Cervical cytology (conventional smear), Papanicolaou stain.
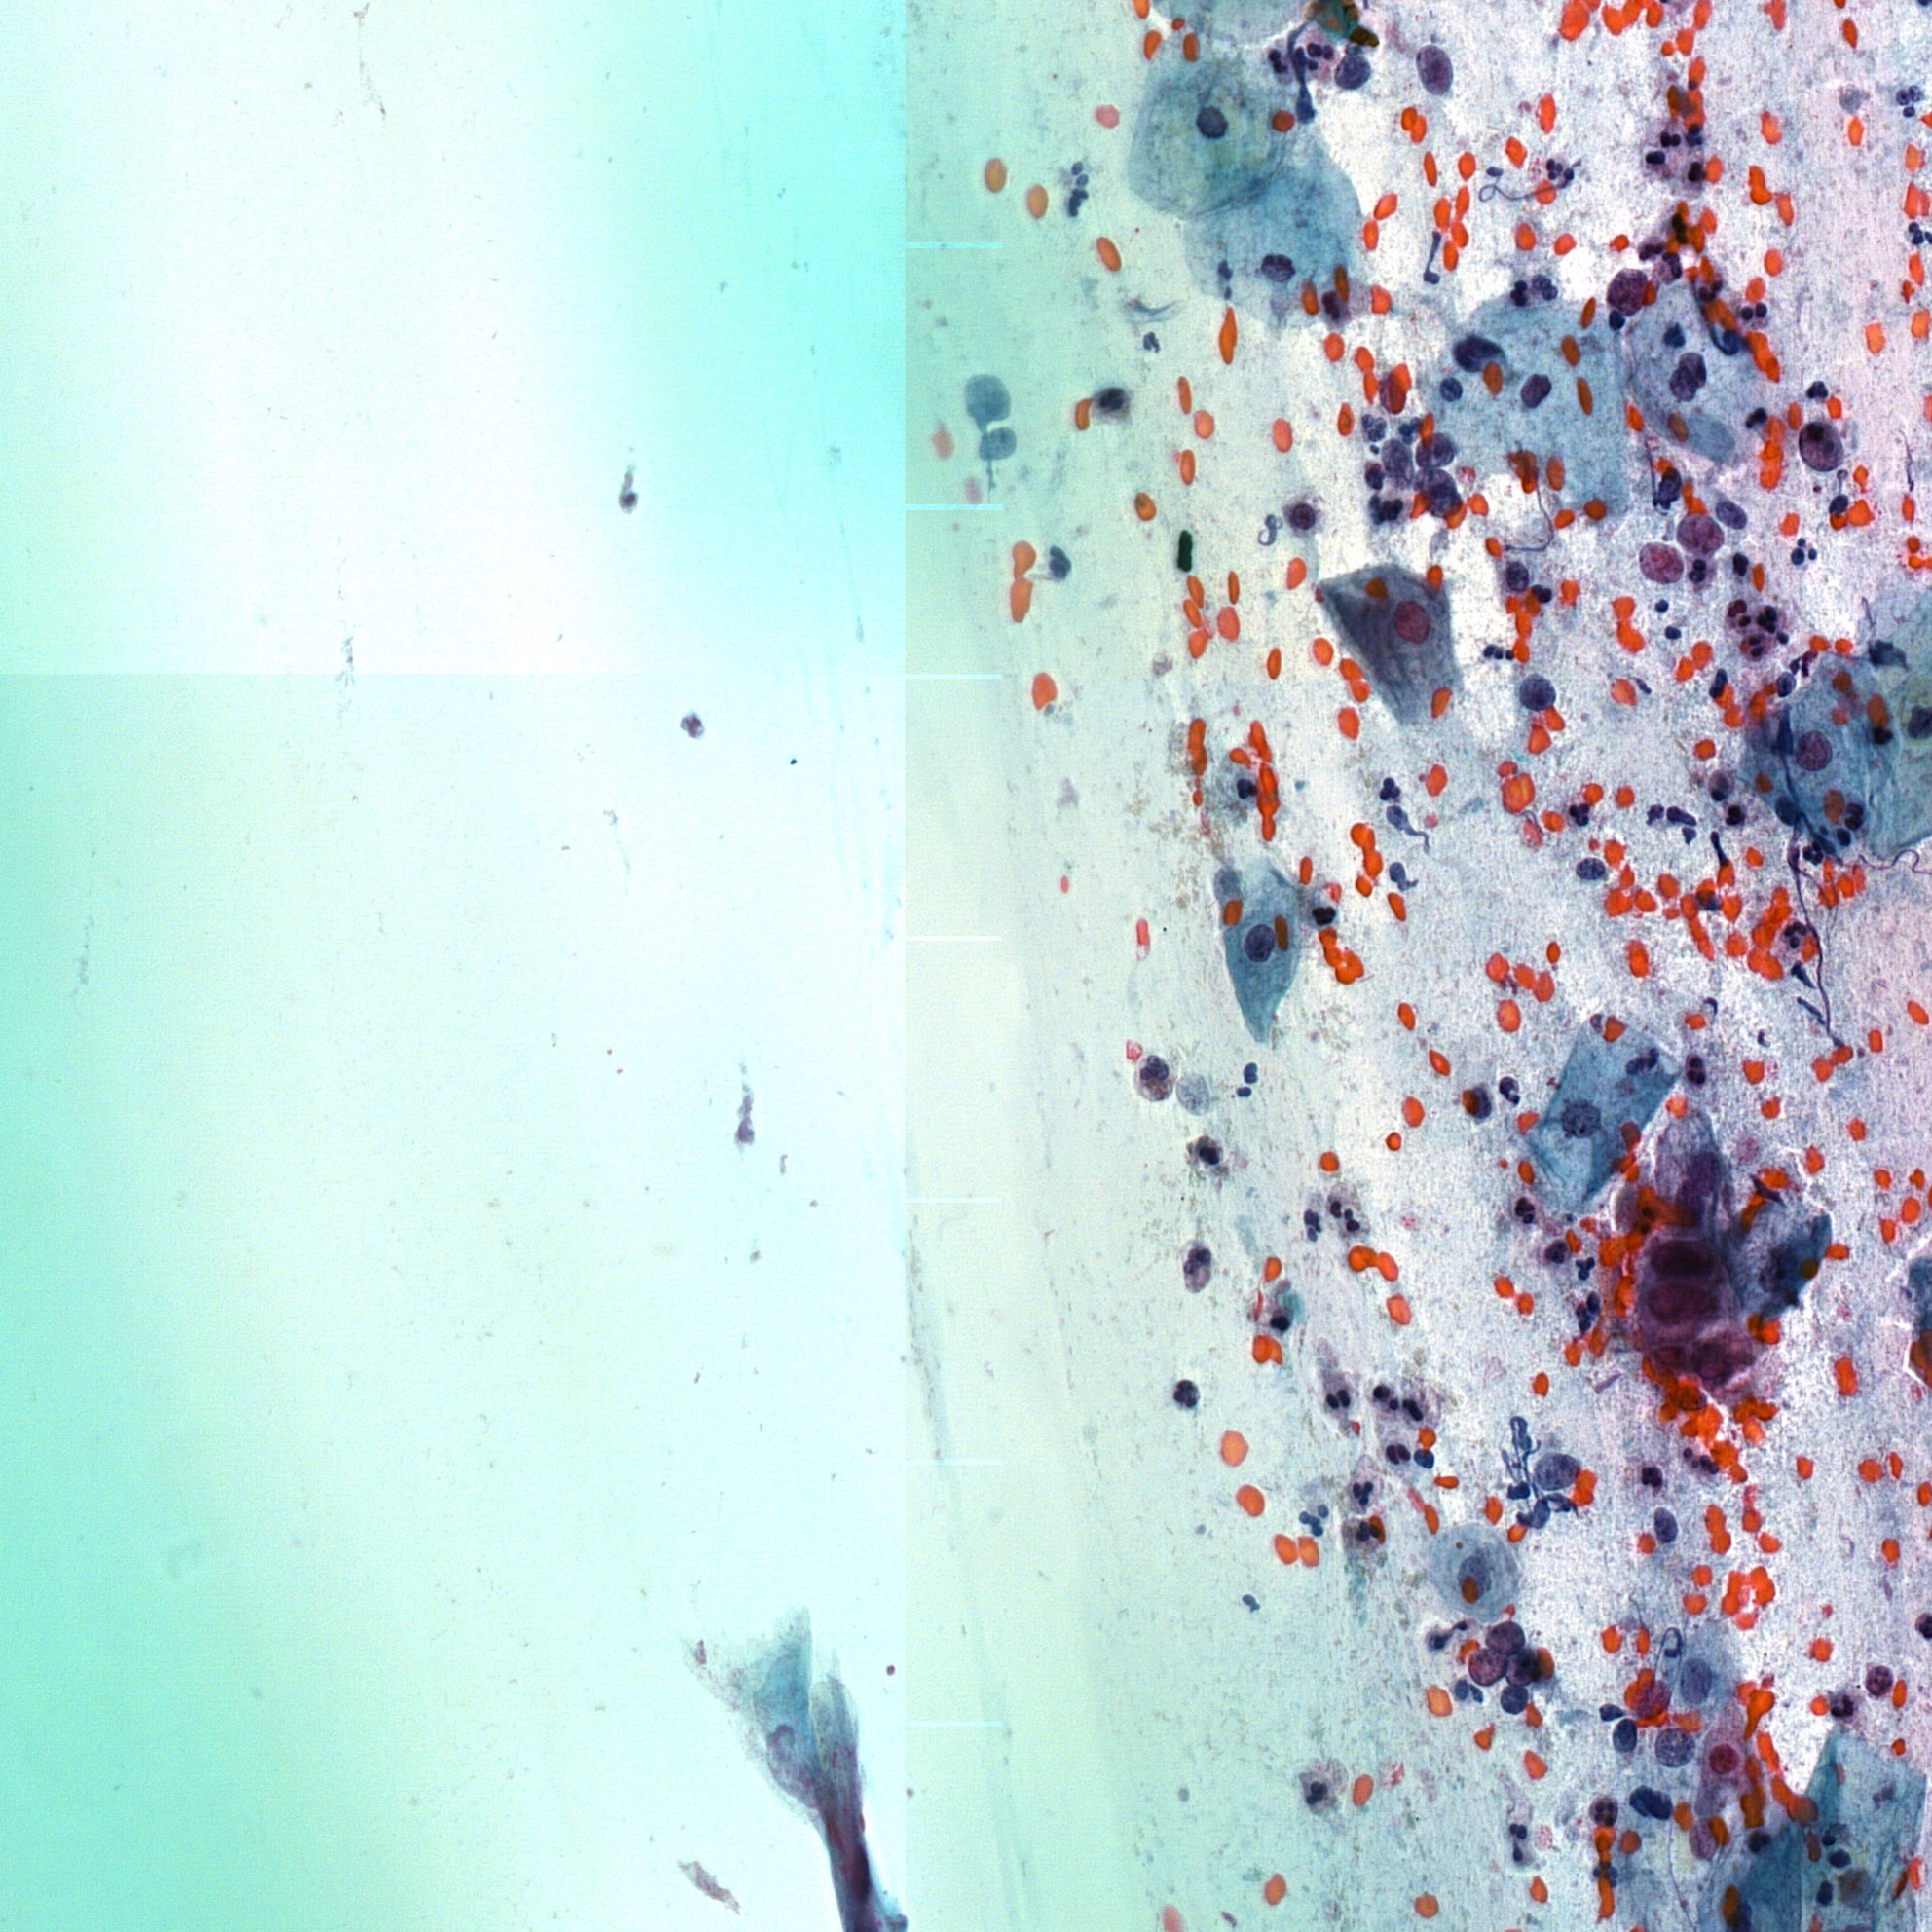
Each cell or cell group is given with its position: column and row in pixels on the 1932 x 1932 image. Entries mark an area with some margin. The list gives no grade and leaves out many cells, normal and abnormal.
Normal cells (NILM): column 1643, row 16; column 1237, row 190; column 1801, row 762; column 1281, row 945; column 1480, row 1573